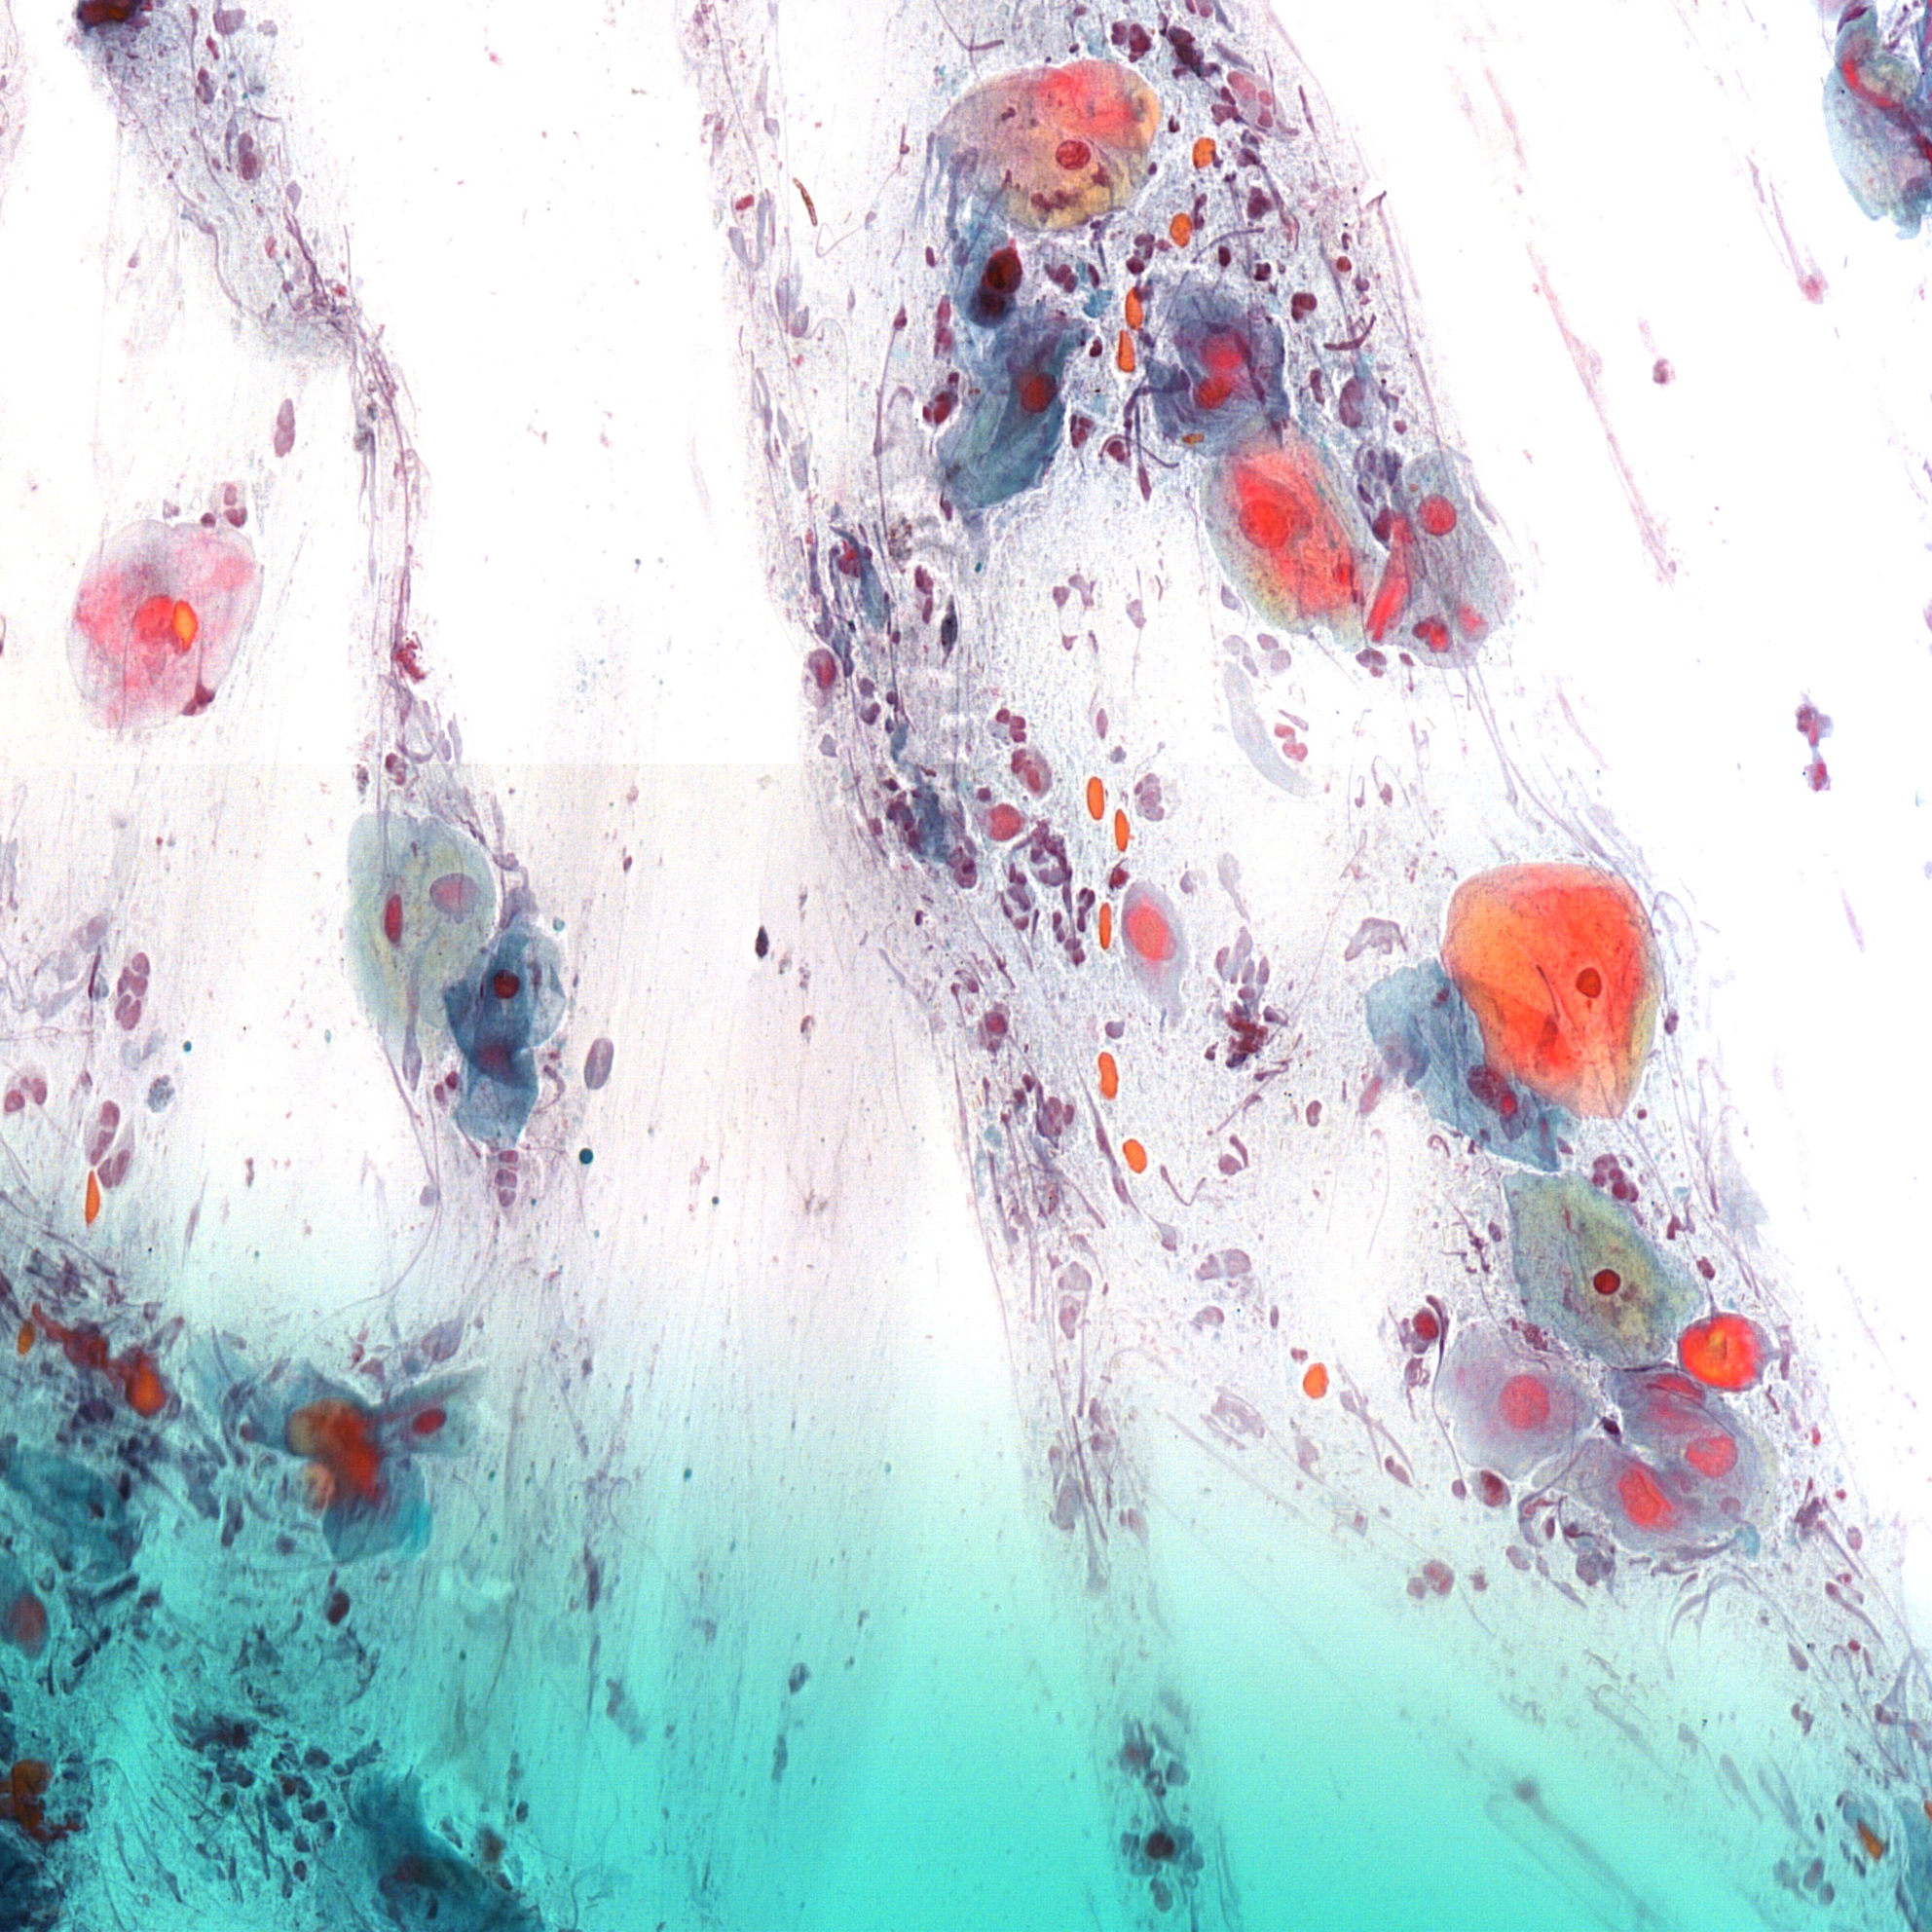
Cervical cytology (conventional smear), Papanicolaou stain.
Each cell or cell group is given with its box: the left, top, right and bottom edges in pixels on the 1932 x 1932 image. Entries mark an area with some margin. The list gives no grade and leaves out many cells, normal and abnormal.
1. No epithelial abnormality (NILM): left=851, top=0, right=1235, bottom=323